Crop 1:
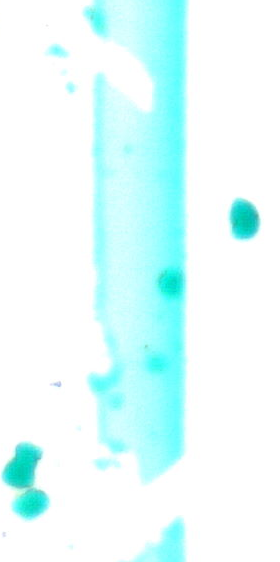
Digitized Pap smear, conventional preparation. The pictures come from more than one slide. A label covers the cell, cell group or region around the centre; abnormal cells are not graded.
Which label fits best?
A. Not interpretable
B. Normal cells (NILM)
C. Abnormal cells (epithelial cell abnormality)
A. Not interpretable
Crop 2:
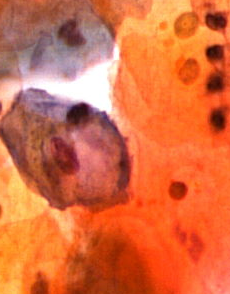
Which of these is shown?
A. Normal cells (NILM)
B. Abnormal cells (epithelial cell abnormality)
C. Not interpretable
A. Normal cells (NILM)
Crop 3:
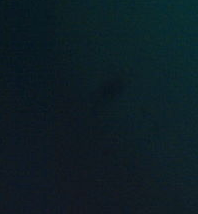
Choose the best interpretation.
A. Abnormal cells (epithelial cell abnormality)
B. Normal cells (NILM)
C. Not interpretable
C. Not interpretable